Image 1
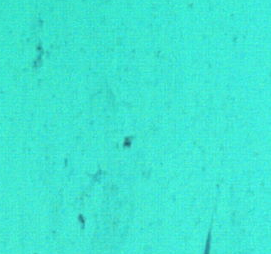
Conventional Pap smear, Papanicolaou stain, scanned with a 20x objective.
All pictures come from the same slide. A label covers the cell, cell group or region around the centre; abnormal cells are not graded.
Interpretation: not interpretable.
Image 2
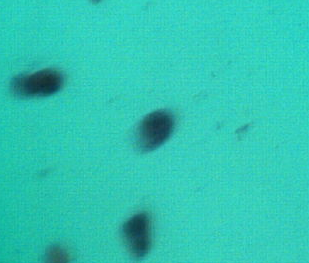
Read as not interpretable.